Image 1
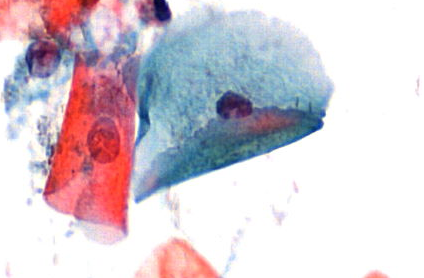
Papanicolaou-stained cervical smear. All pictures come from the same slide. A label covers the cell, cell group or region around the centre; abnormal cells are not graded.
{"screening_result": "normal cells (NILM)"}
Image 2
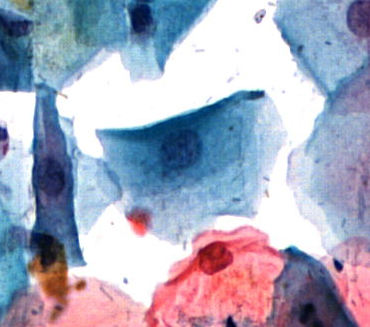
{"screening_result": "normal cells (NILM)"}